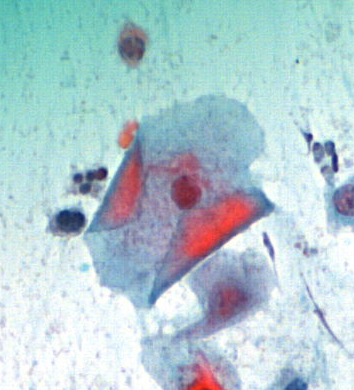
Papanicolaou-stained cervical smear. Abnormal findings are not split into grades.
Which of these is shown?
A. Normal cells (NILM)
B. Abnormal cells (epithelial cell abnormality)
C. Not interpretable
A. Normal cells (NILM)